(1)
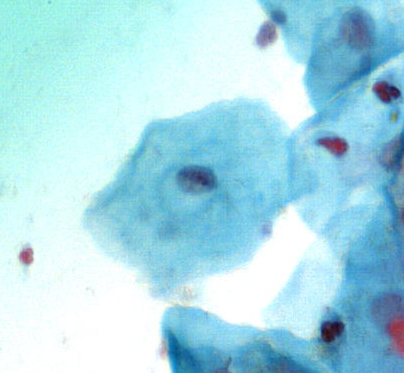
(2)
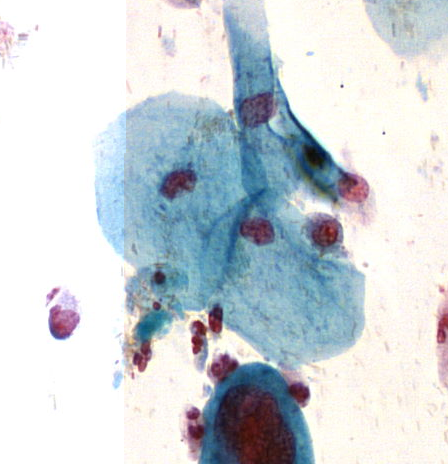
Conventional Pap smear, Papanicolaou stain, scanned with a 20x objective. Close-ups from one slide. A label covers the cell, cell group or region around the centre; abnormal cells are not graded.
Image 1: normal cells (NILM)
Image 2: abnormal cells (epithelial cell abnormality)